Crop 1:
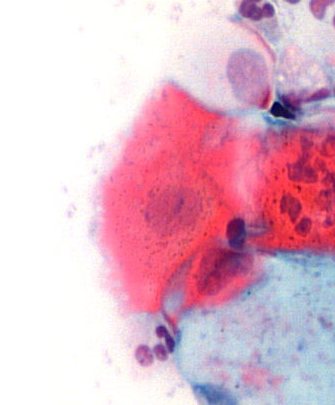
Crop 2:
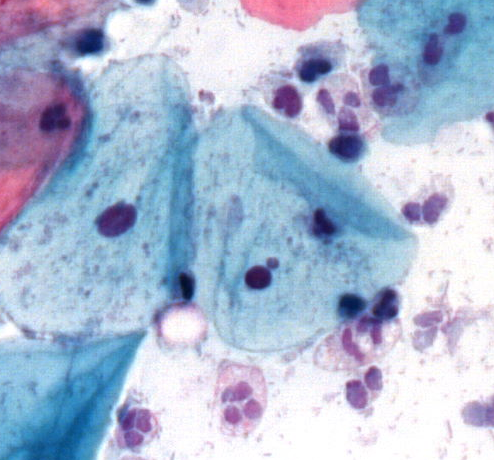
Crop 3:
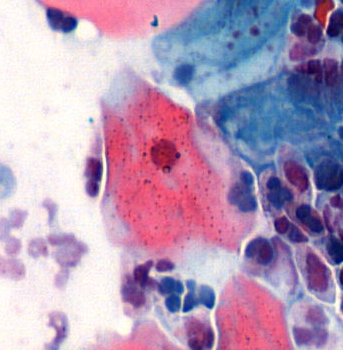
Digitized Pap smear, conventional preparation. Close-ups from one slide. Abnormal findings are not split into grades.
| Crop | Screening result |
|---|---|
| 1 | epithelial cell abnormality |
| 2 | negative for intraepithelial lesion or malignancy (NILM) |
| 3 | negative for intraepithelial lesion or malignancy (NILM) |